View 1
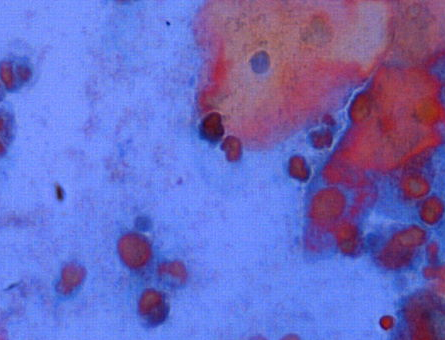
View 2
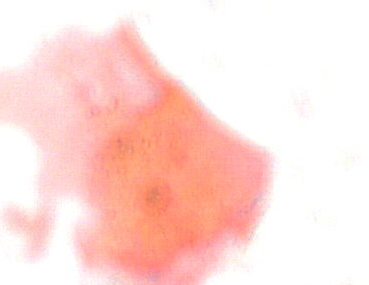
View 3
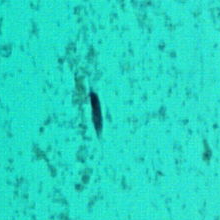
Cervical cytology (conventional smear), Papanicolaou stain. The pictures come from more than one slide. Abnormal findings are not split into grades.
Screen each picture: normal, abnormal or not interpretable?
View 1: not interpretable
View 2: not interpretable
View 3: not interpretable